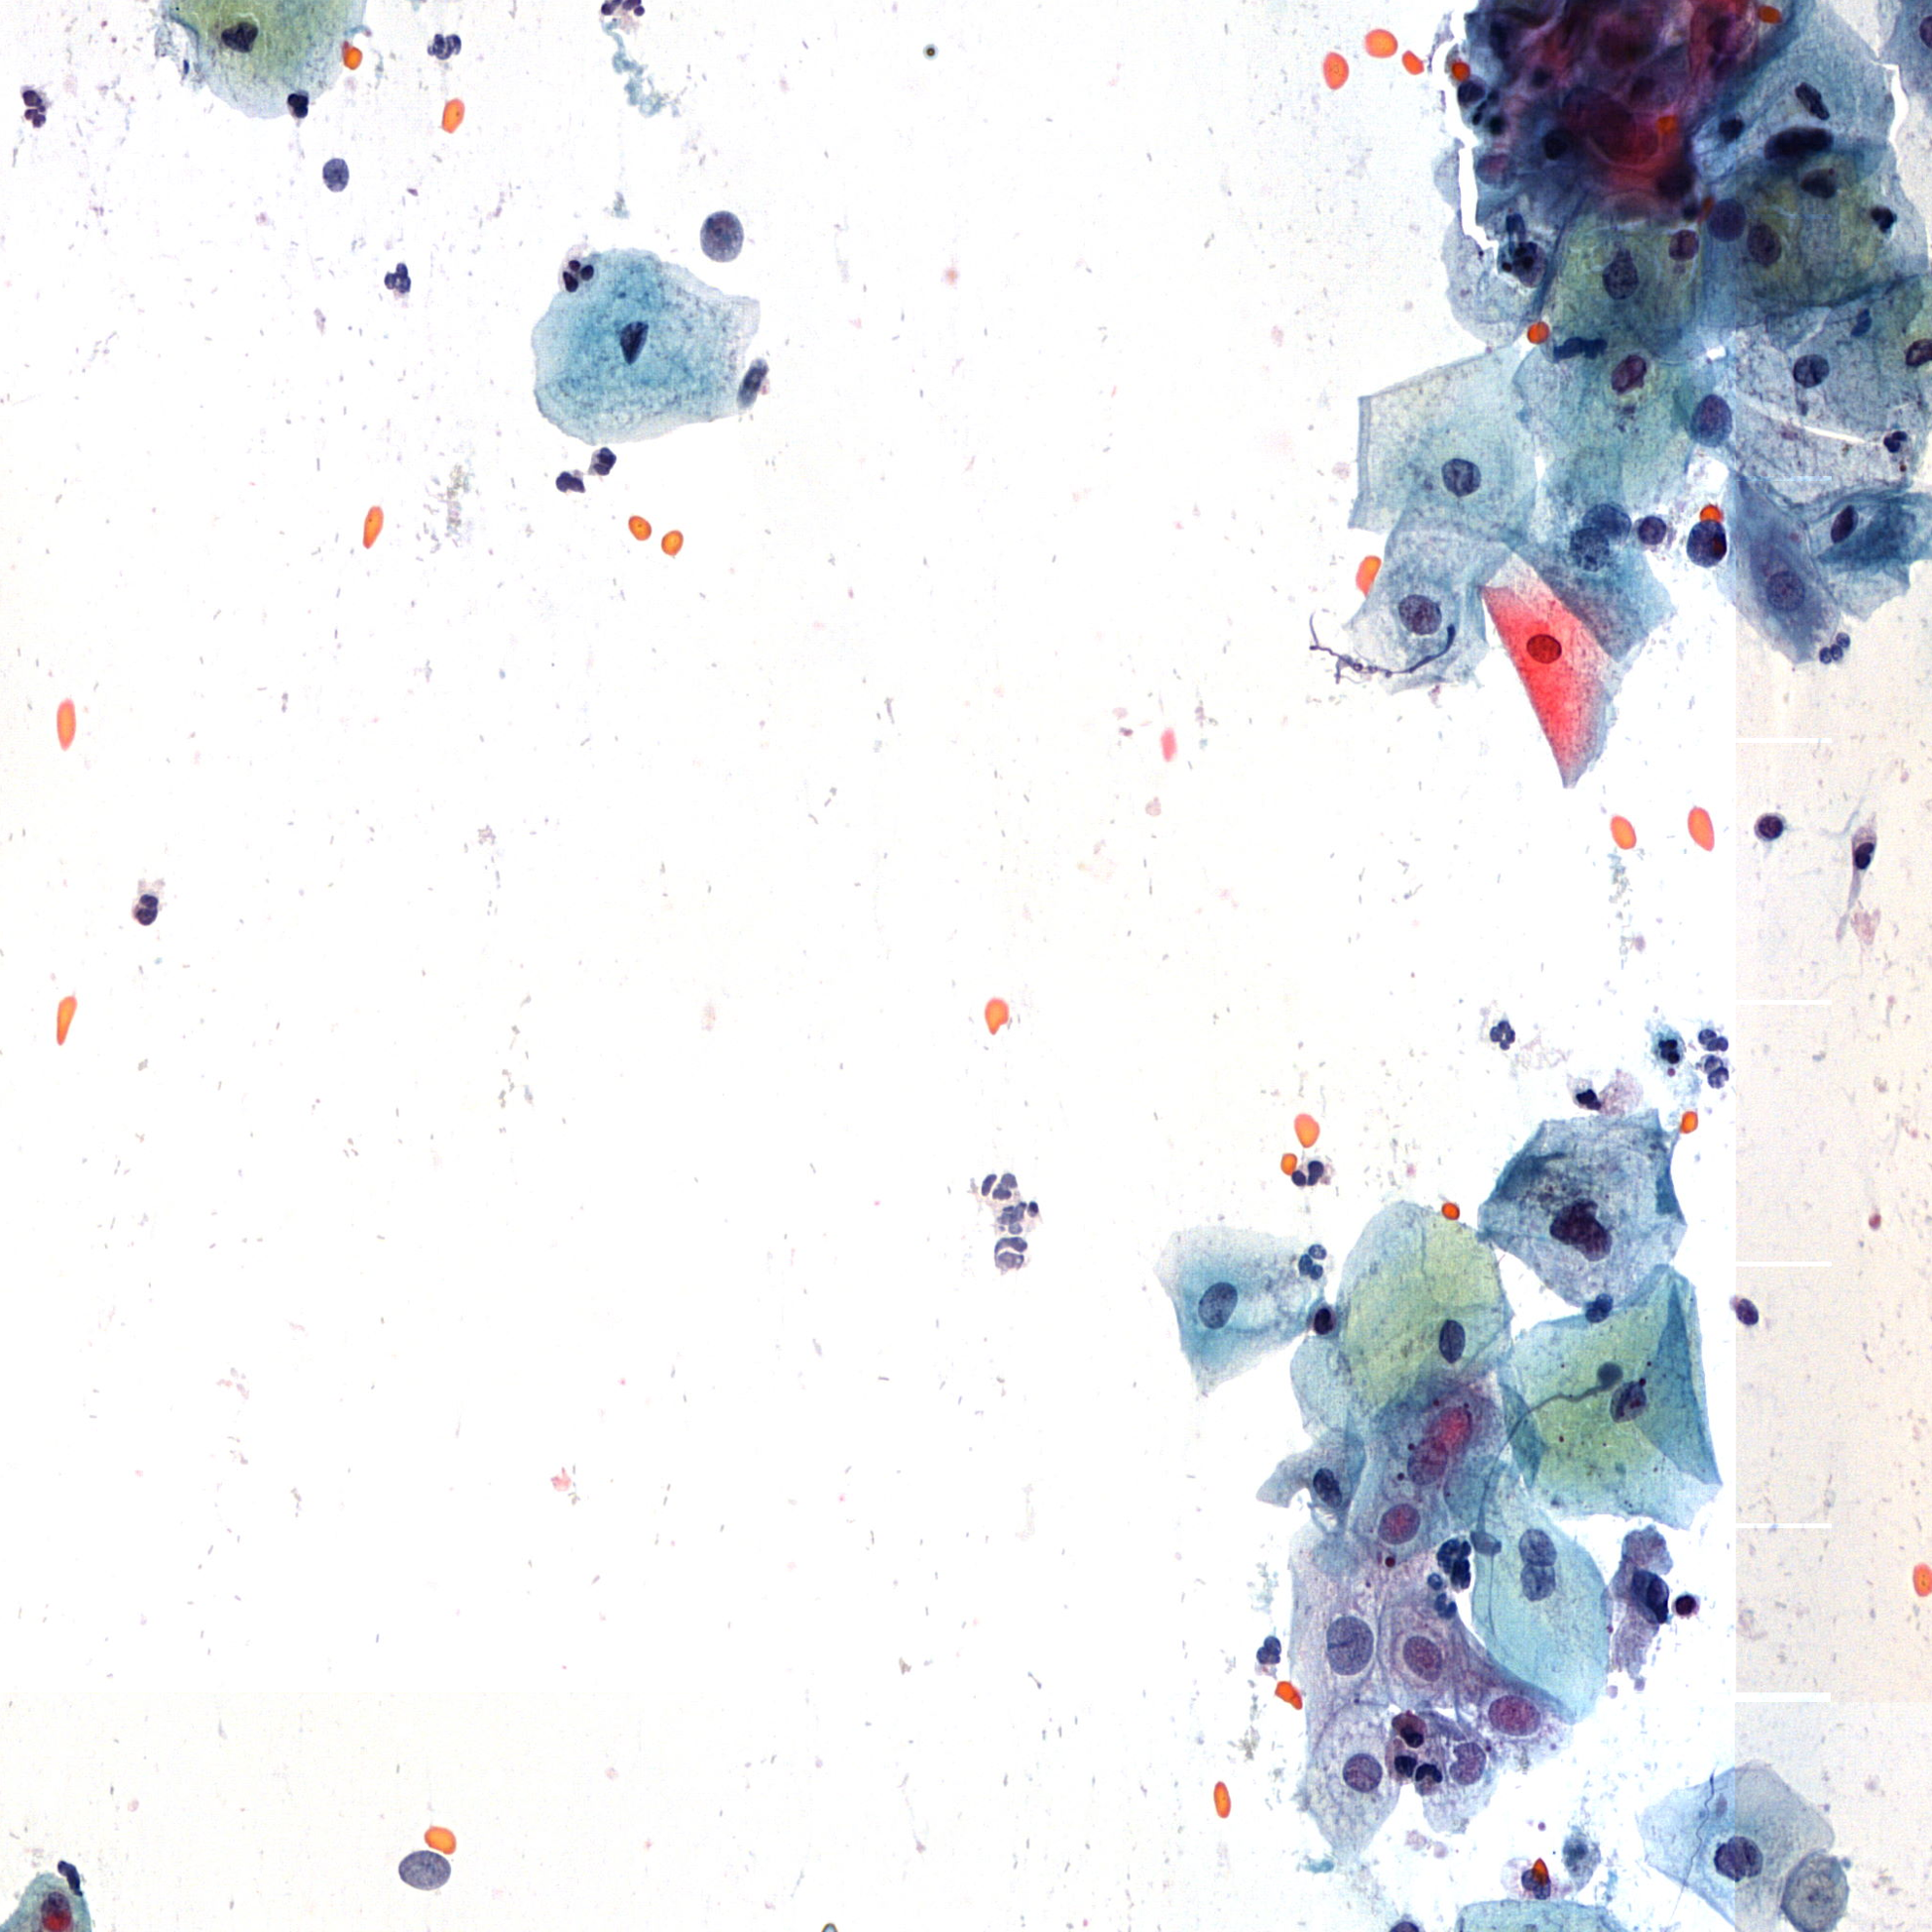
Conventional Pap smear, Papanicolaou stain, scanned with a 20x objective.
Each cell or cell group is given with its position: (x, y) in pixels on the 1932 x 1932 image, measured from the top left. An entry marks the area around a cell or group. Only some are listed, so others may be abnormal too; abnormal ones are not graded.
1. Normal cells (NILM): (1915, 34)
2. Normal cells (NILM): (274, 48)
3. Normal cells (NILM): (633, 351)
4. Normal cells (NILM): (1870, 367)
5. Abnormal cells (epithelial cell abnormality): (1588, 1487)
6. Abnormal cells (epithelial cell abnormality): (1736, 1843)